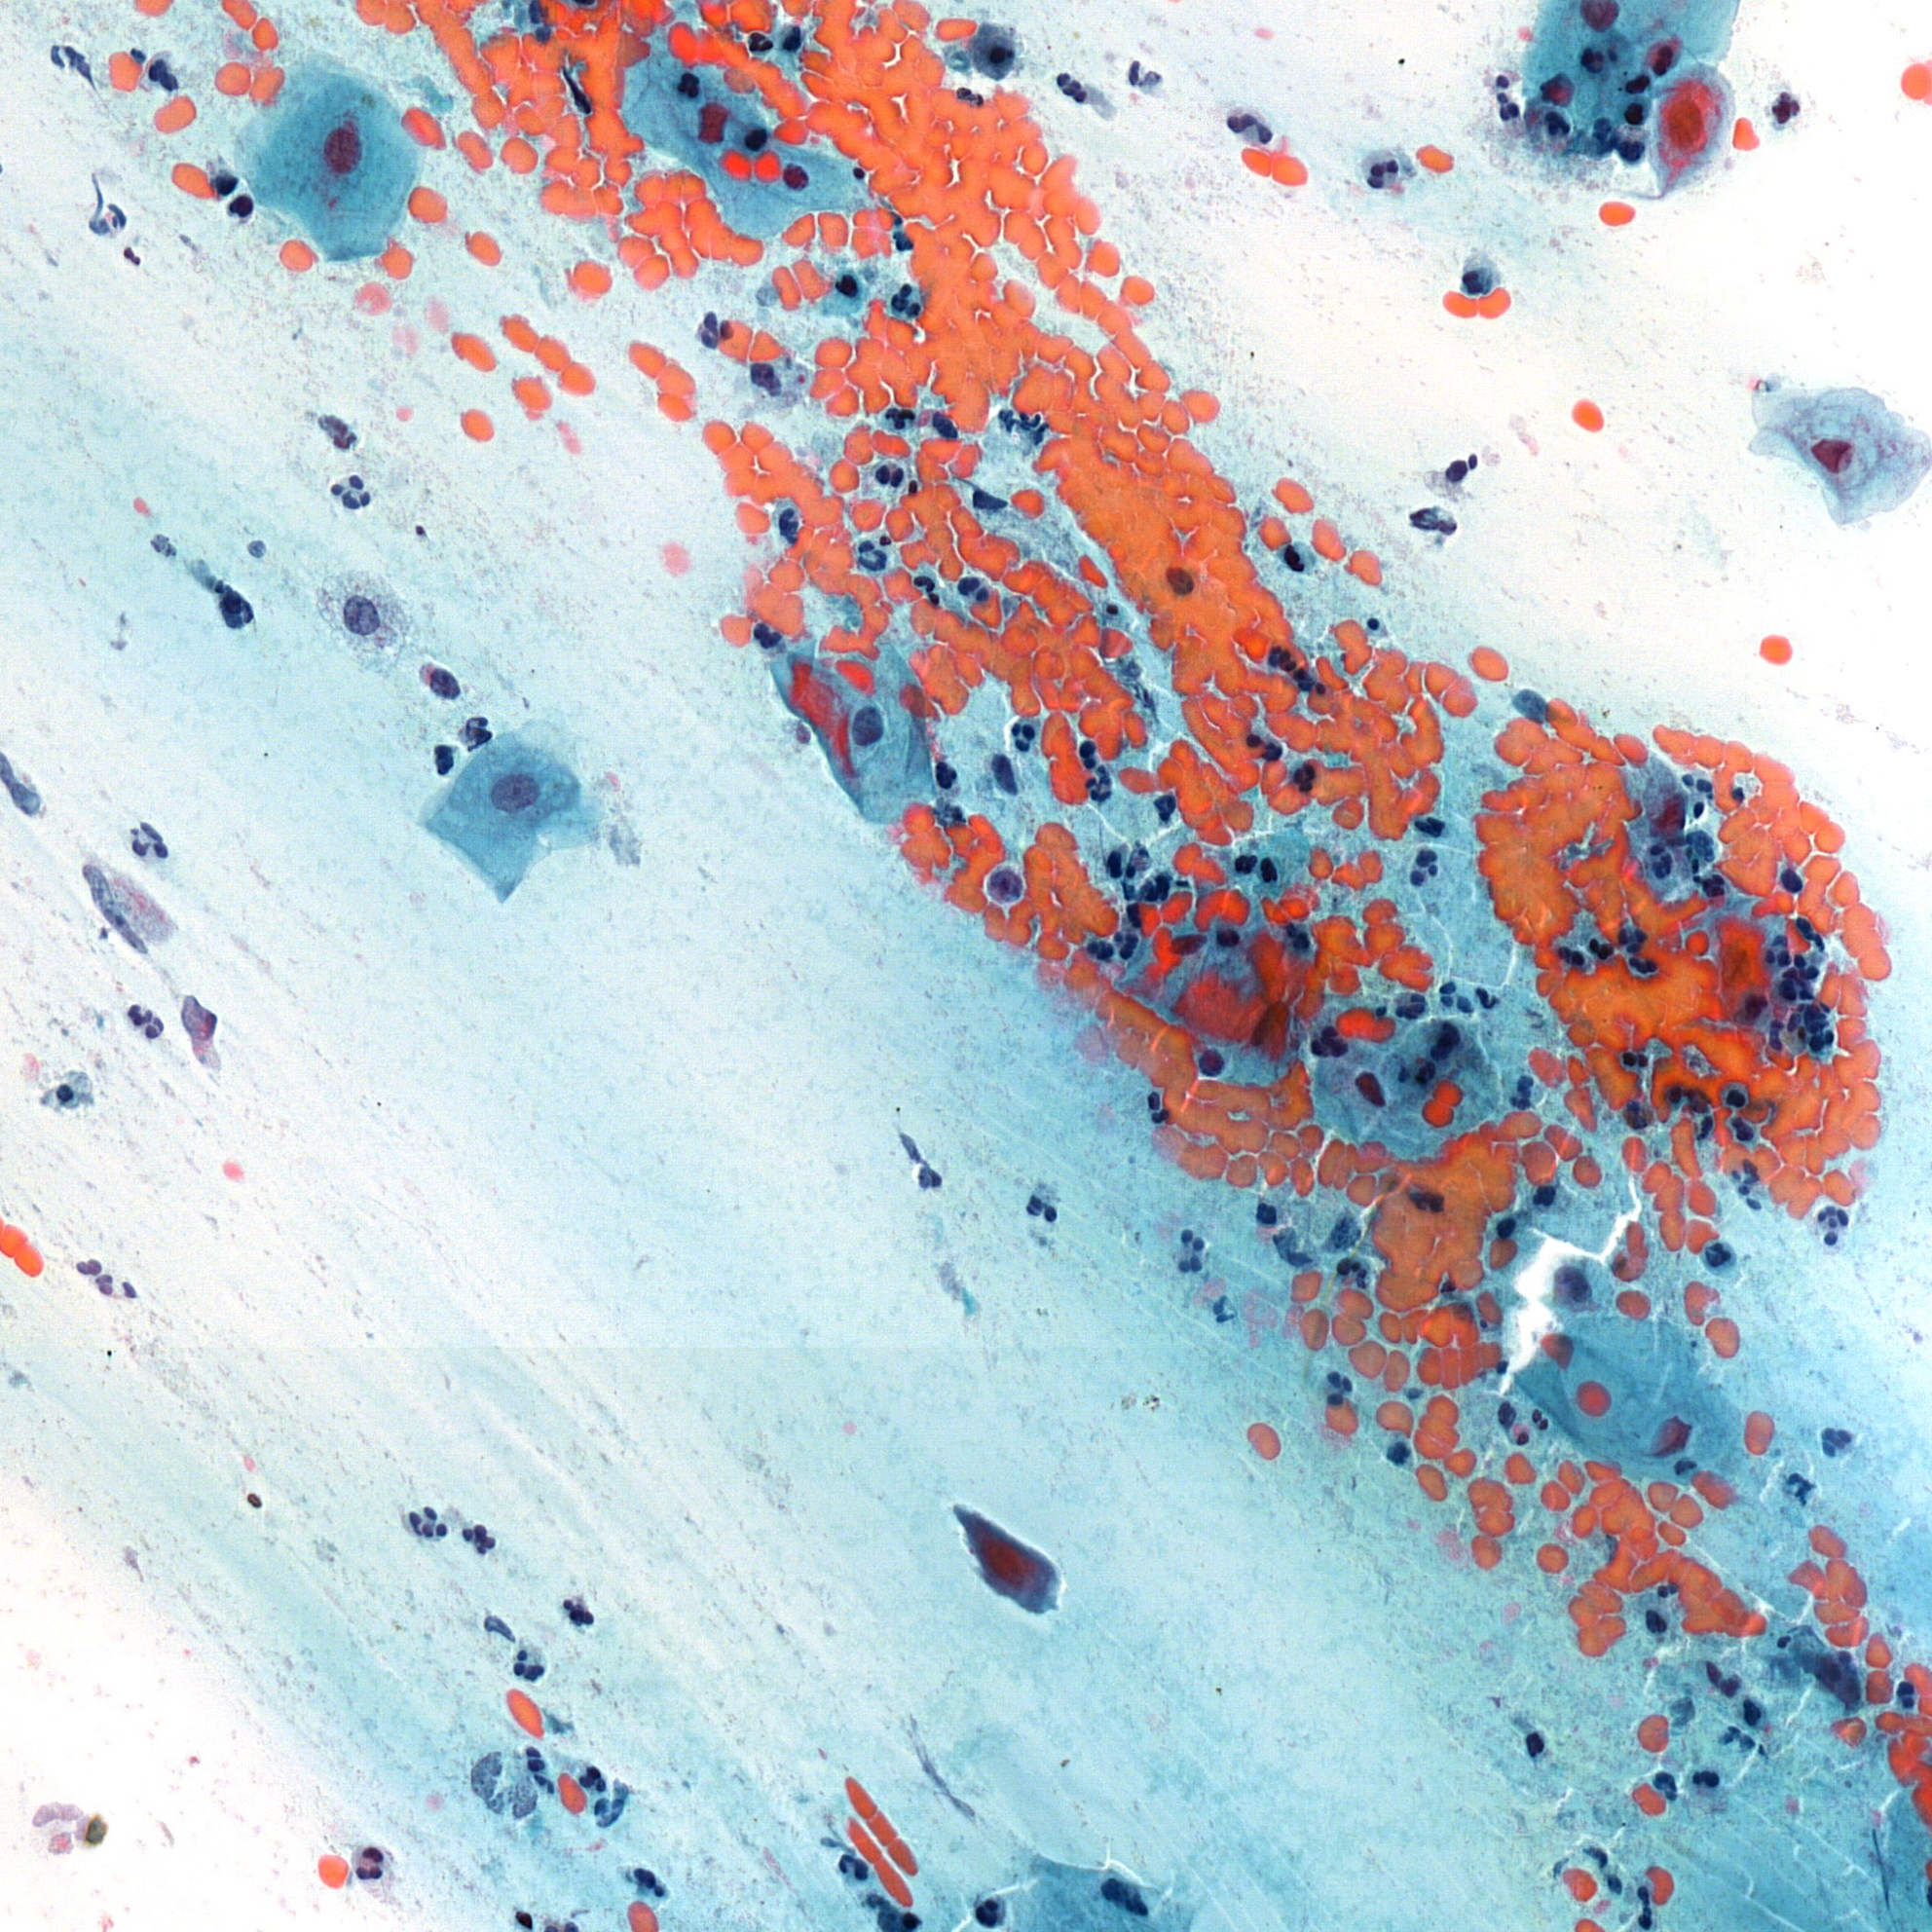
Conventional Pap smear, Papanicolaou stain, scanned with a 20x objective.
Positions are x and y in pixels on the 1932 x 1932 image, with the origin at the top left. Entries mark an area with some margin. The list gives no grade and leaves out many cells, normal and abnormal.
Normal, NILM: x=314, y=173; x=1826, y=447; x=512, y=811; x=1649, y=1374